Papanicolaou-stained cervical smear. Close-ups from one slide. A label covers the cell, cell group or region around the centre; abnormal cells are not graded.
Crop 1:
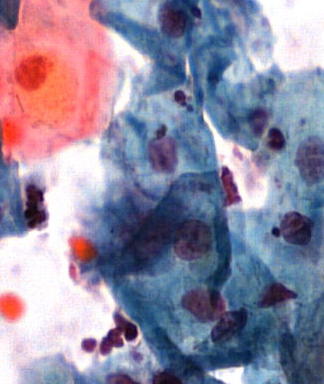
Read as abnormal epithelial cells.
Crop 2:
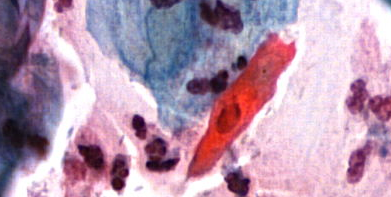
Seen here: normal, NILM.
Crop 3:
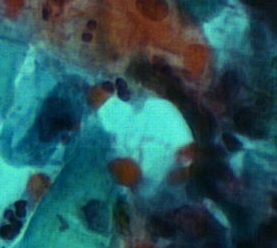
Abnormal epithelial cells.
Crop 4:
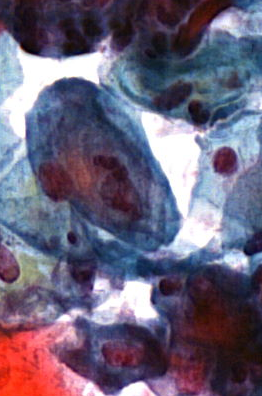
Interpretation: abnormal epithelial cells.
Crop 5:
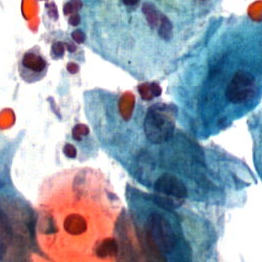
Interpretation: abnormal epithelial cells.
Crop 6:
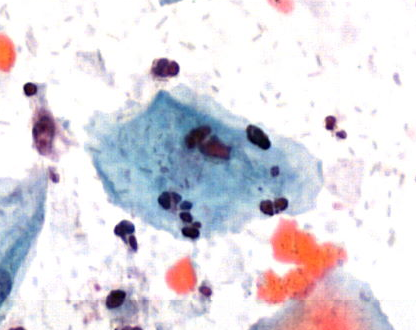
Normal, NILM.
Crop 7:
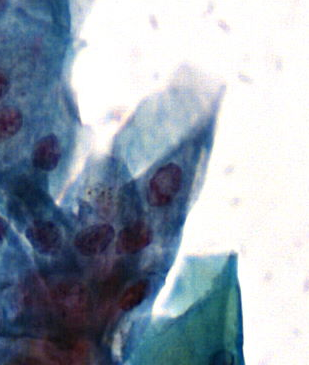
Normal, NILM.
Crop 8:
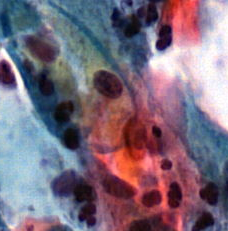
Seen here: normal, NILM.